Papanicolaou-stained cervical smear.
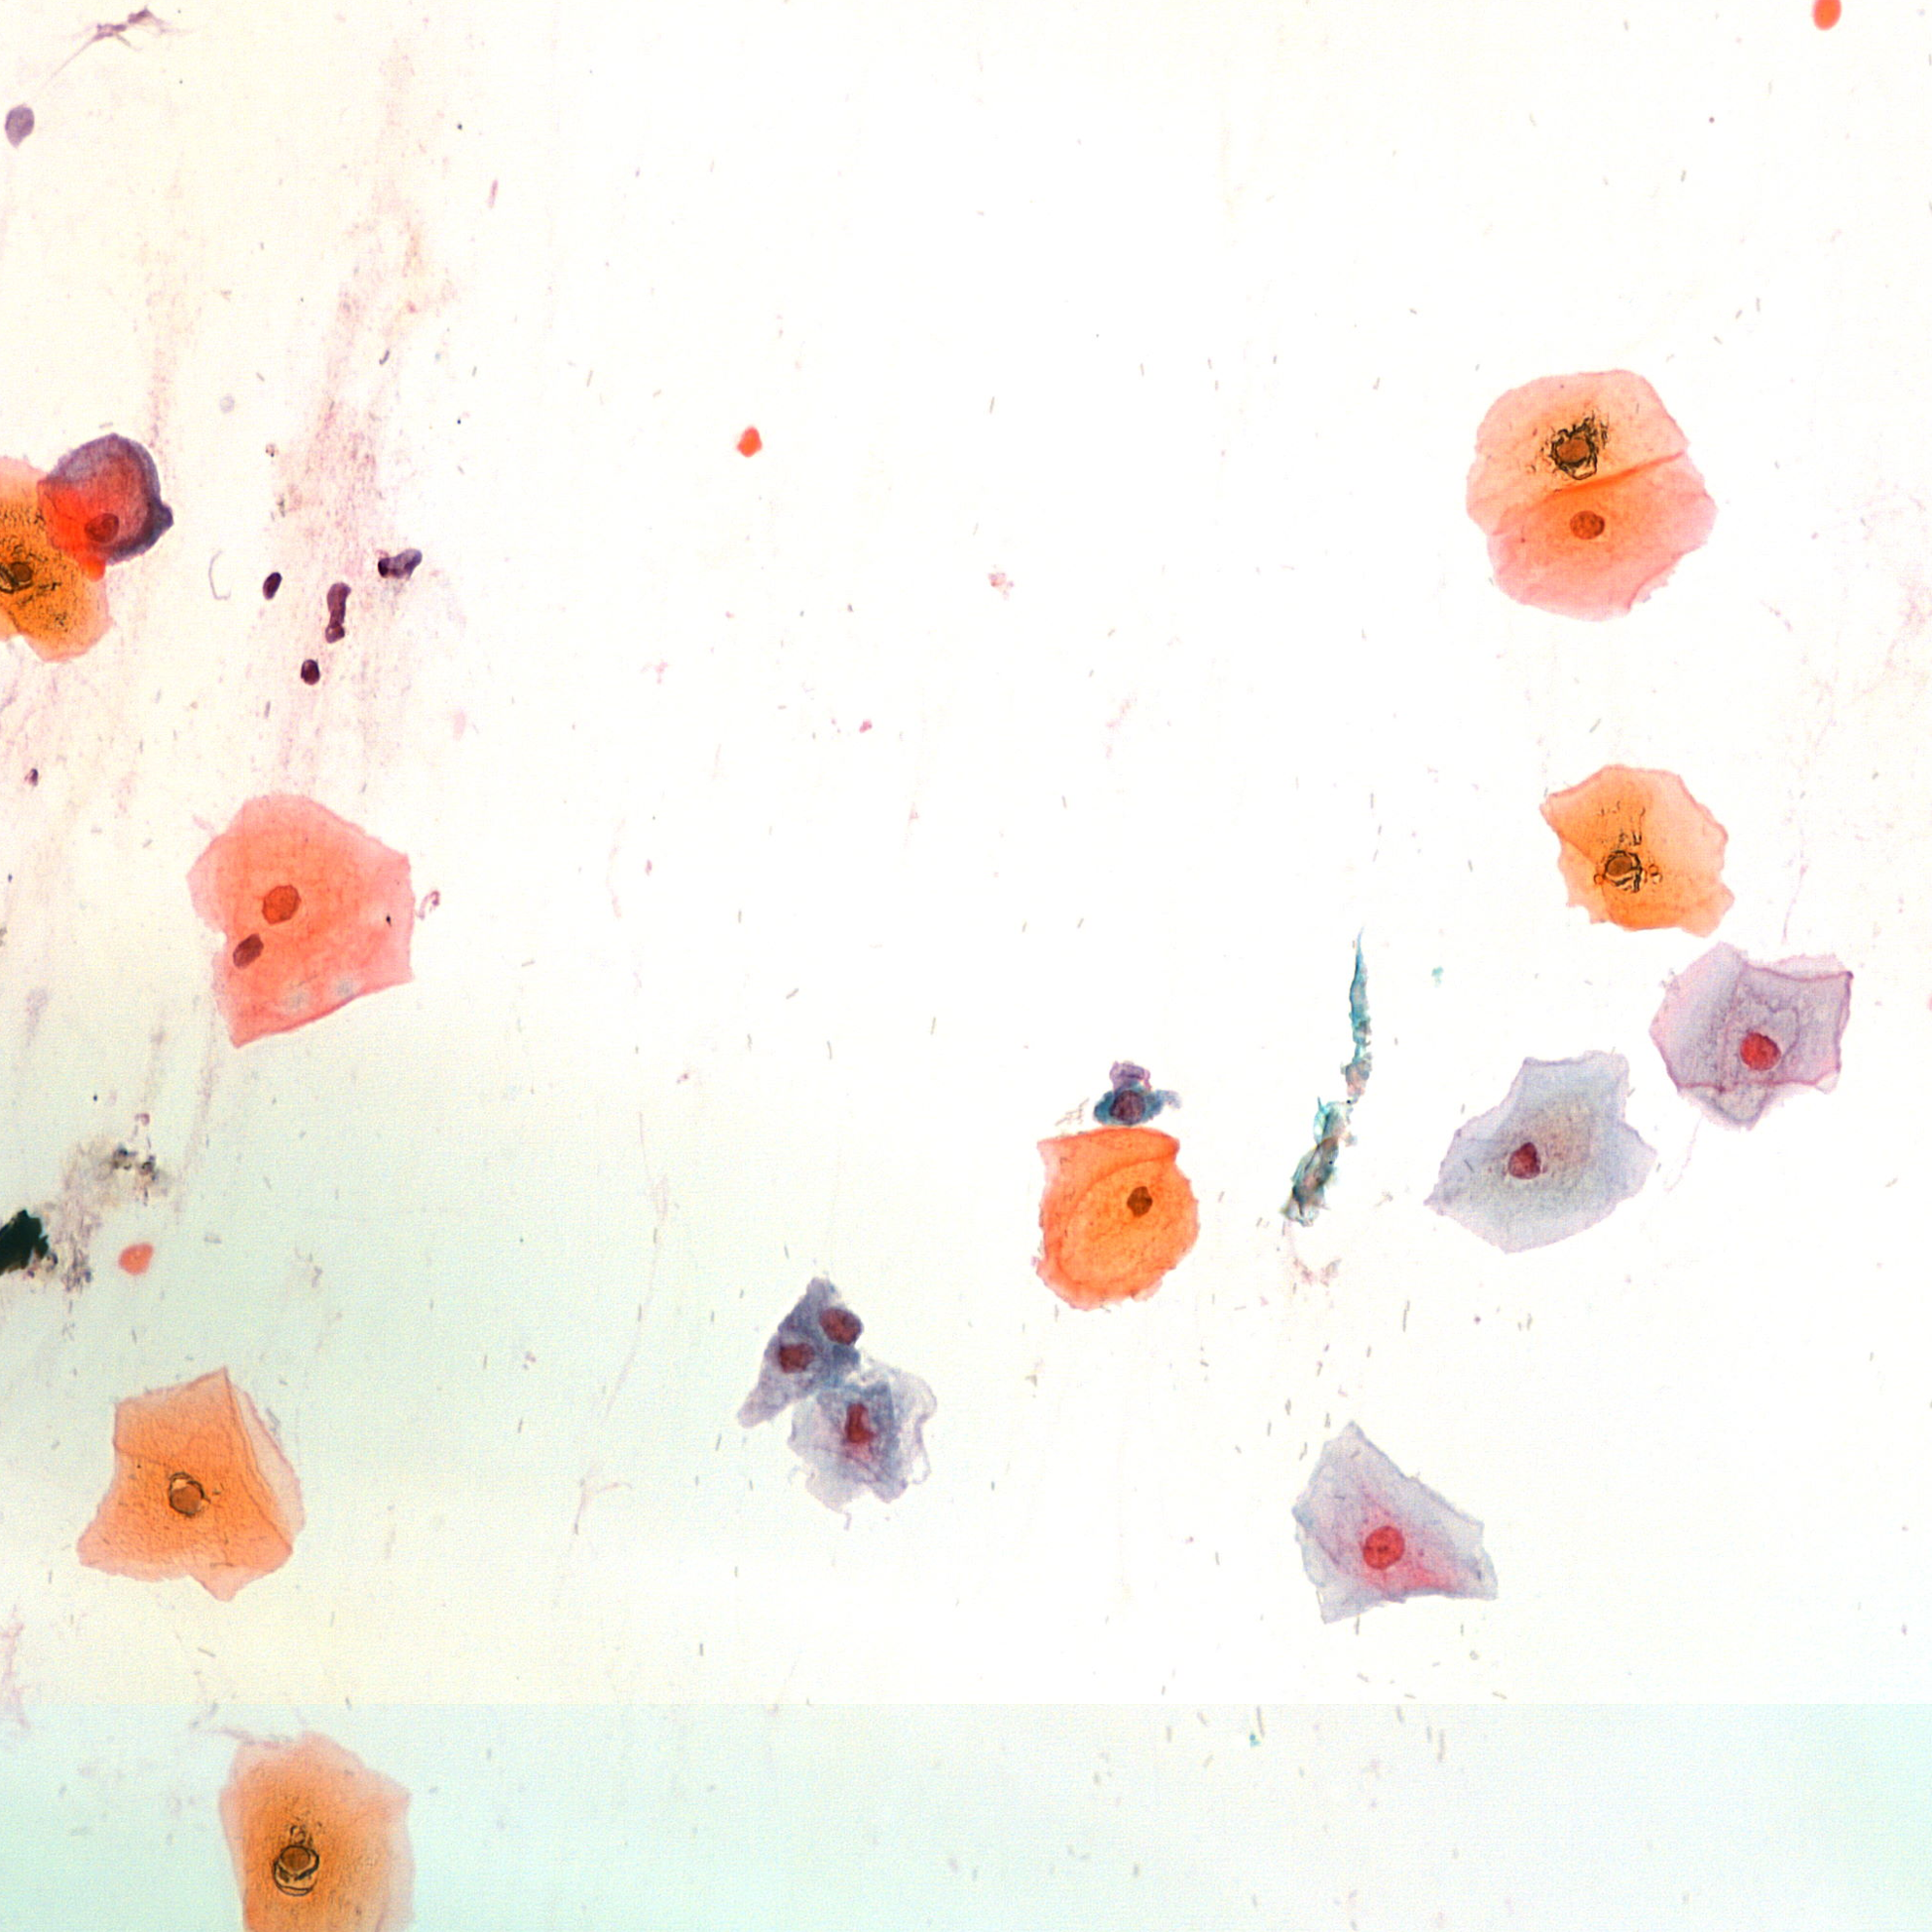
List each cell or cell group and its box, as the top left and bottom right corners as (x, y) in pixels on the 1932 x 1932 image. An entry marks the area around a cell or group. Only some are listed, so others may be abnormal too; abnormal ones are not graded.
1. Normal cells (NILM): (0, 390), (223, 753)
2. Normal cells (NILM): (124, 729), (507, 1113)
3. Normal cells (NILM): (24, 1293), (392, 1661)
4. Normal cells (NILM): (1226, 1438), (1553, 1692)
5. Normal cells (NILM): (142, 1650), (470, 1932)